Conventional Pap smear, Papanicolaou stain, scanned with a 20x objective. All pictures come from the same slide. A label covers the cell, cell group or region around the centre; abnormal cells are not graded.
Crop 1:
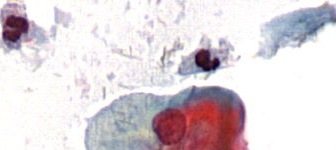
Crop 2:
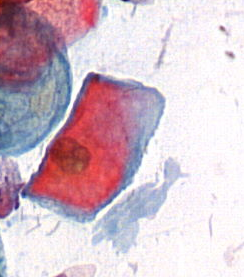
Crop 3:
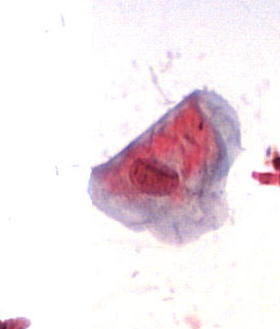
{"crop_1": "not interpretable", "crop_2": "normal cells (NILM)", "crop_3": "normal cells (NILM)"}